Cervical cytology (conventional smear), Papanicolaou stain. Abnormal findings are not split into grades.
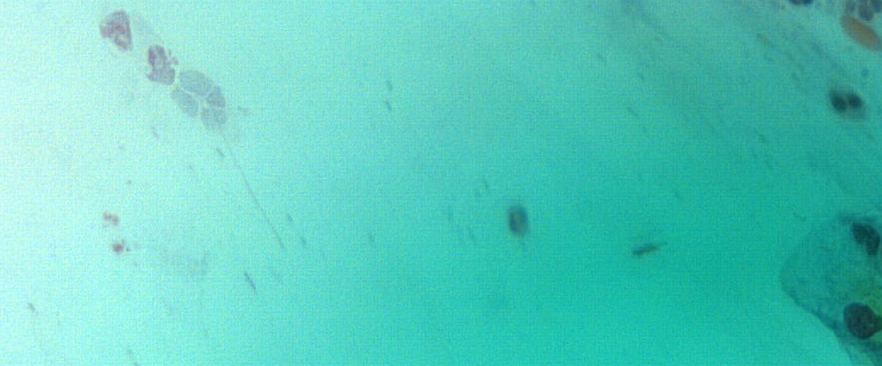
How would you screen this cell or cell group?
Classified as not suitable for evaluation.